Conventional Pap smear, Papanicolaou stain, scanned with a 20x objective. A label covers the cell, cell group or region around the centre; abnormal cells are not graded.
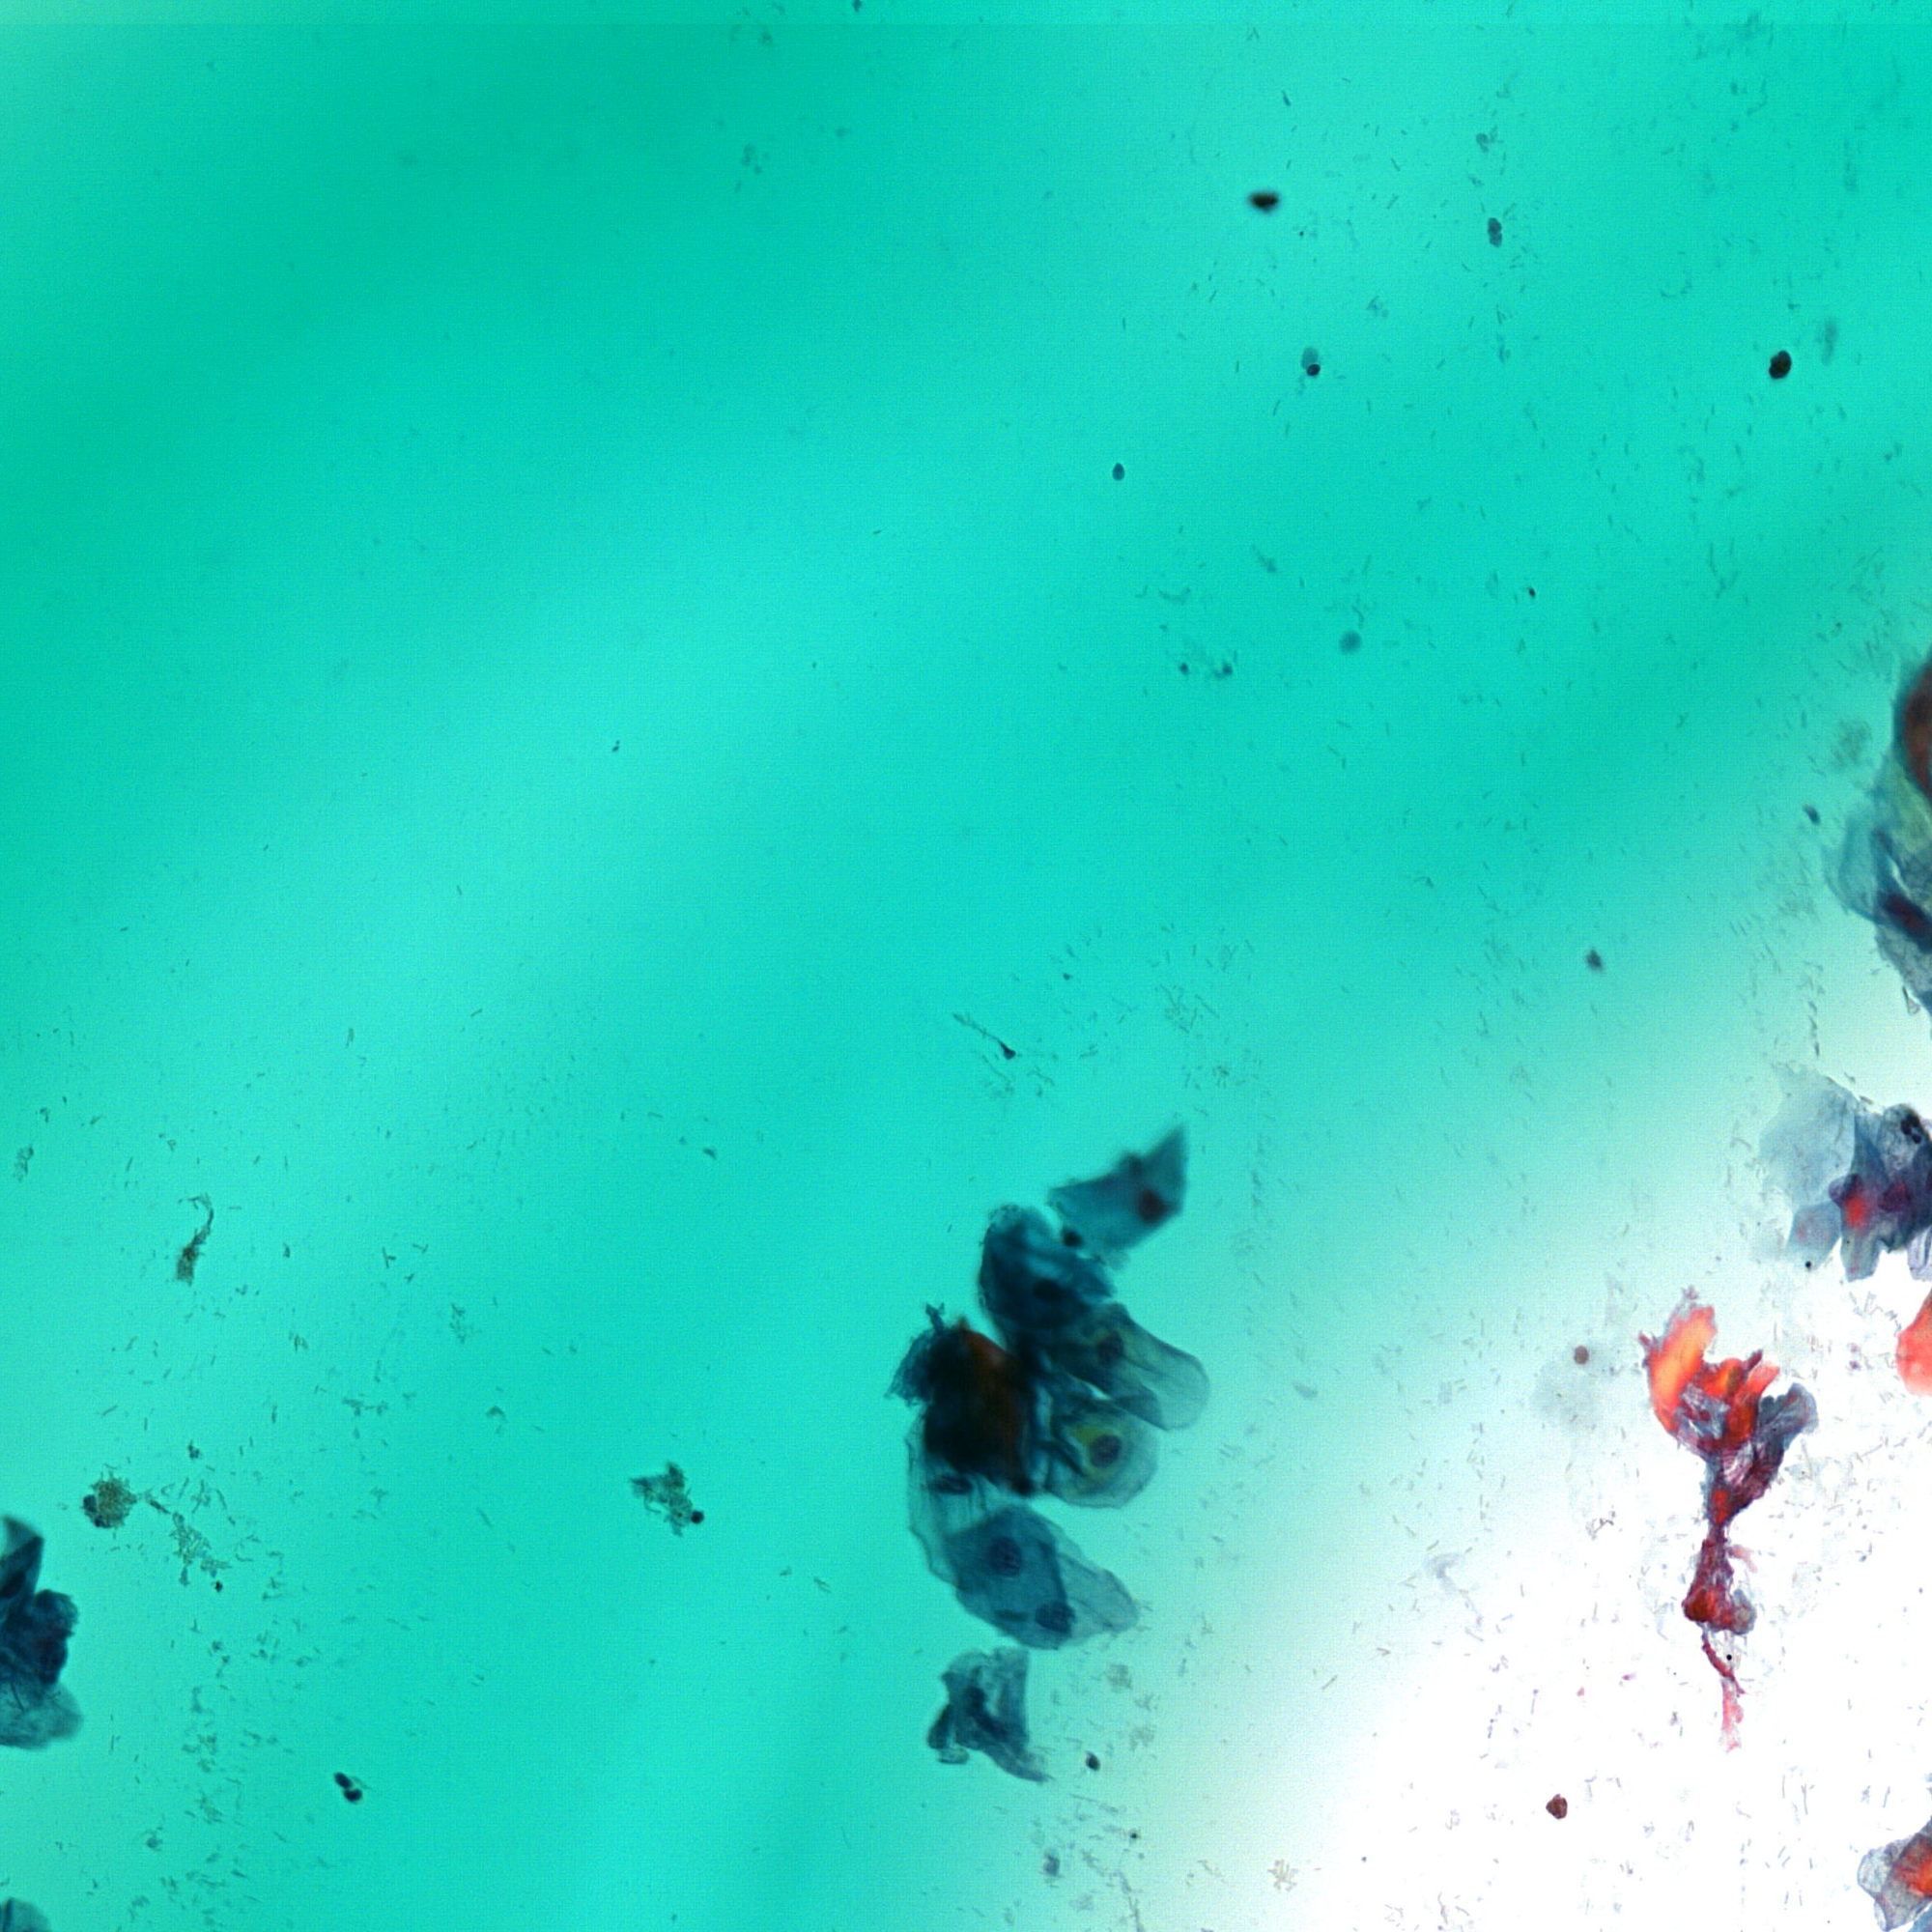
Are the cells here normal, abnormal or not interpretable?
Read as unsuitable for assessment.